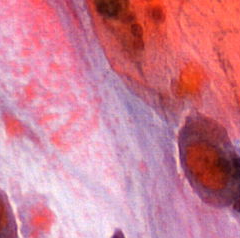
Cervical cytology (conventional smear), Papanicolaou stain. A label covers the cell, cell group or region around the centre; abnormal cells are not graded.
Interpretation: not suitable for evaluation.